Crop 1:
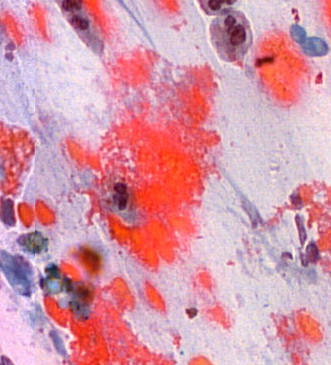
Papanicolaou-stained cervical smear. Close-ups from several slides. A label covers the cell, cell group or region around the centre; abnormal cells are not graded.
{"screening_result": "not interpretable"}
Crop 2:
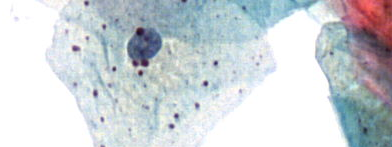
{"screening_result": "normal cells (NILM)"}